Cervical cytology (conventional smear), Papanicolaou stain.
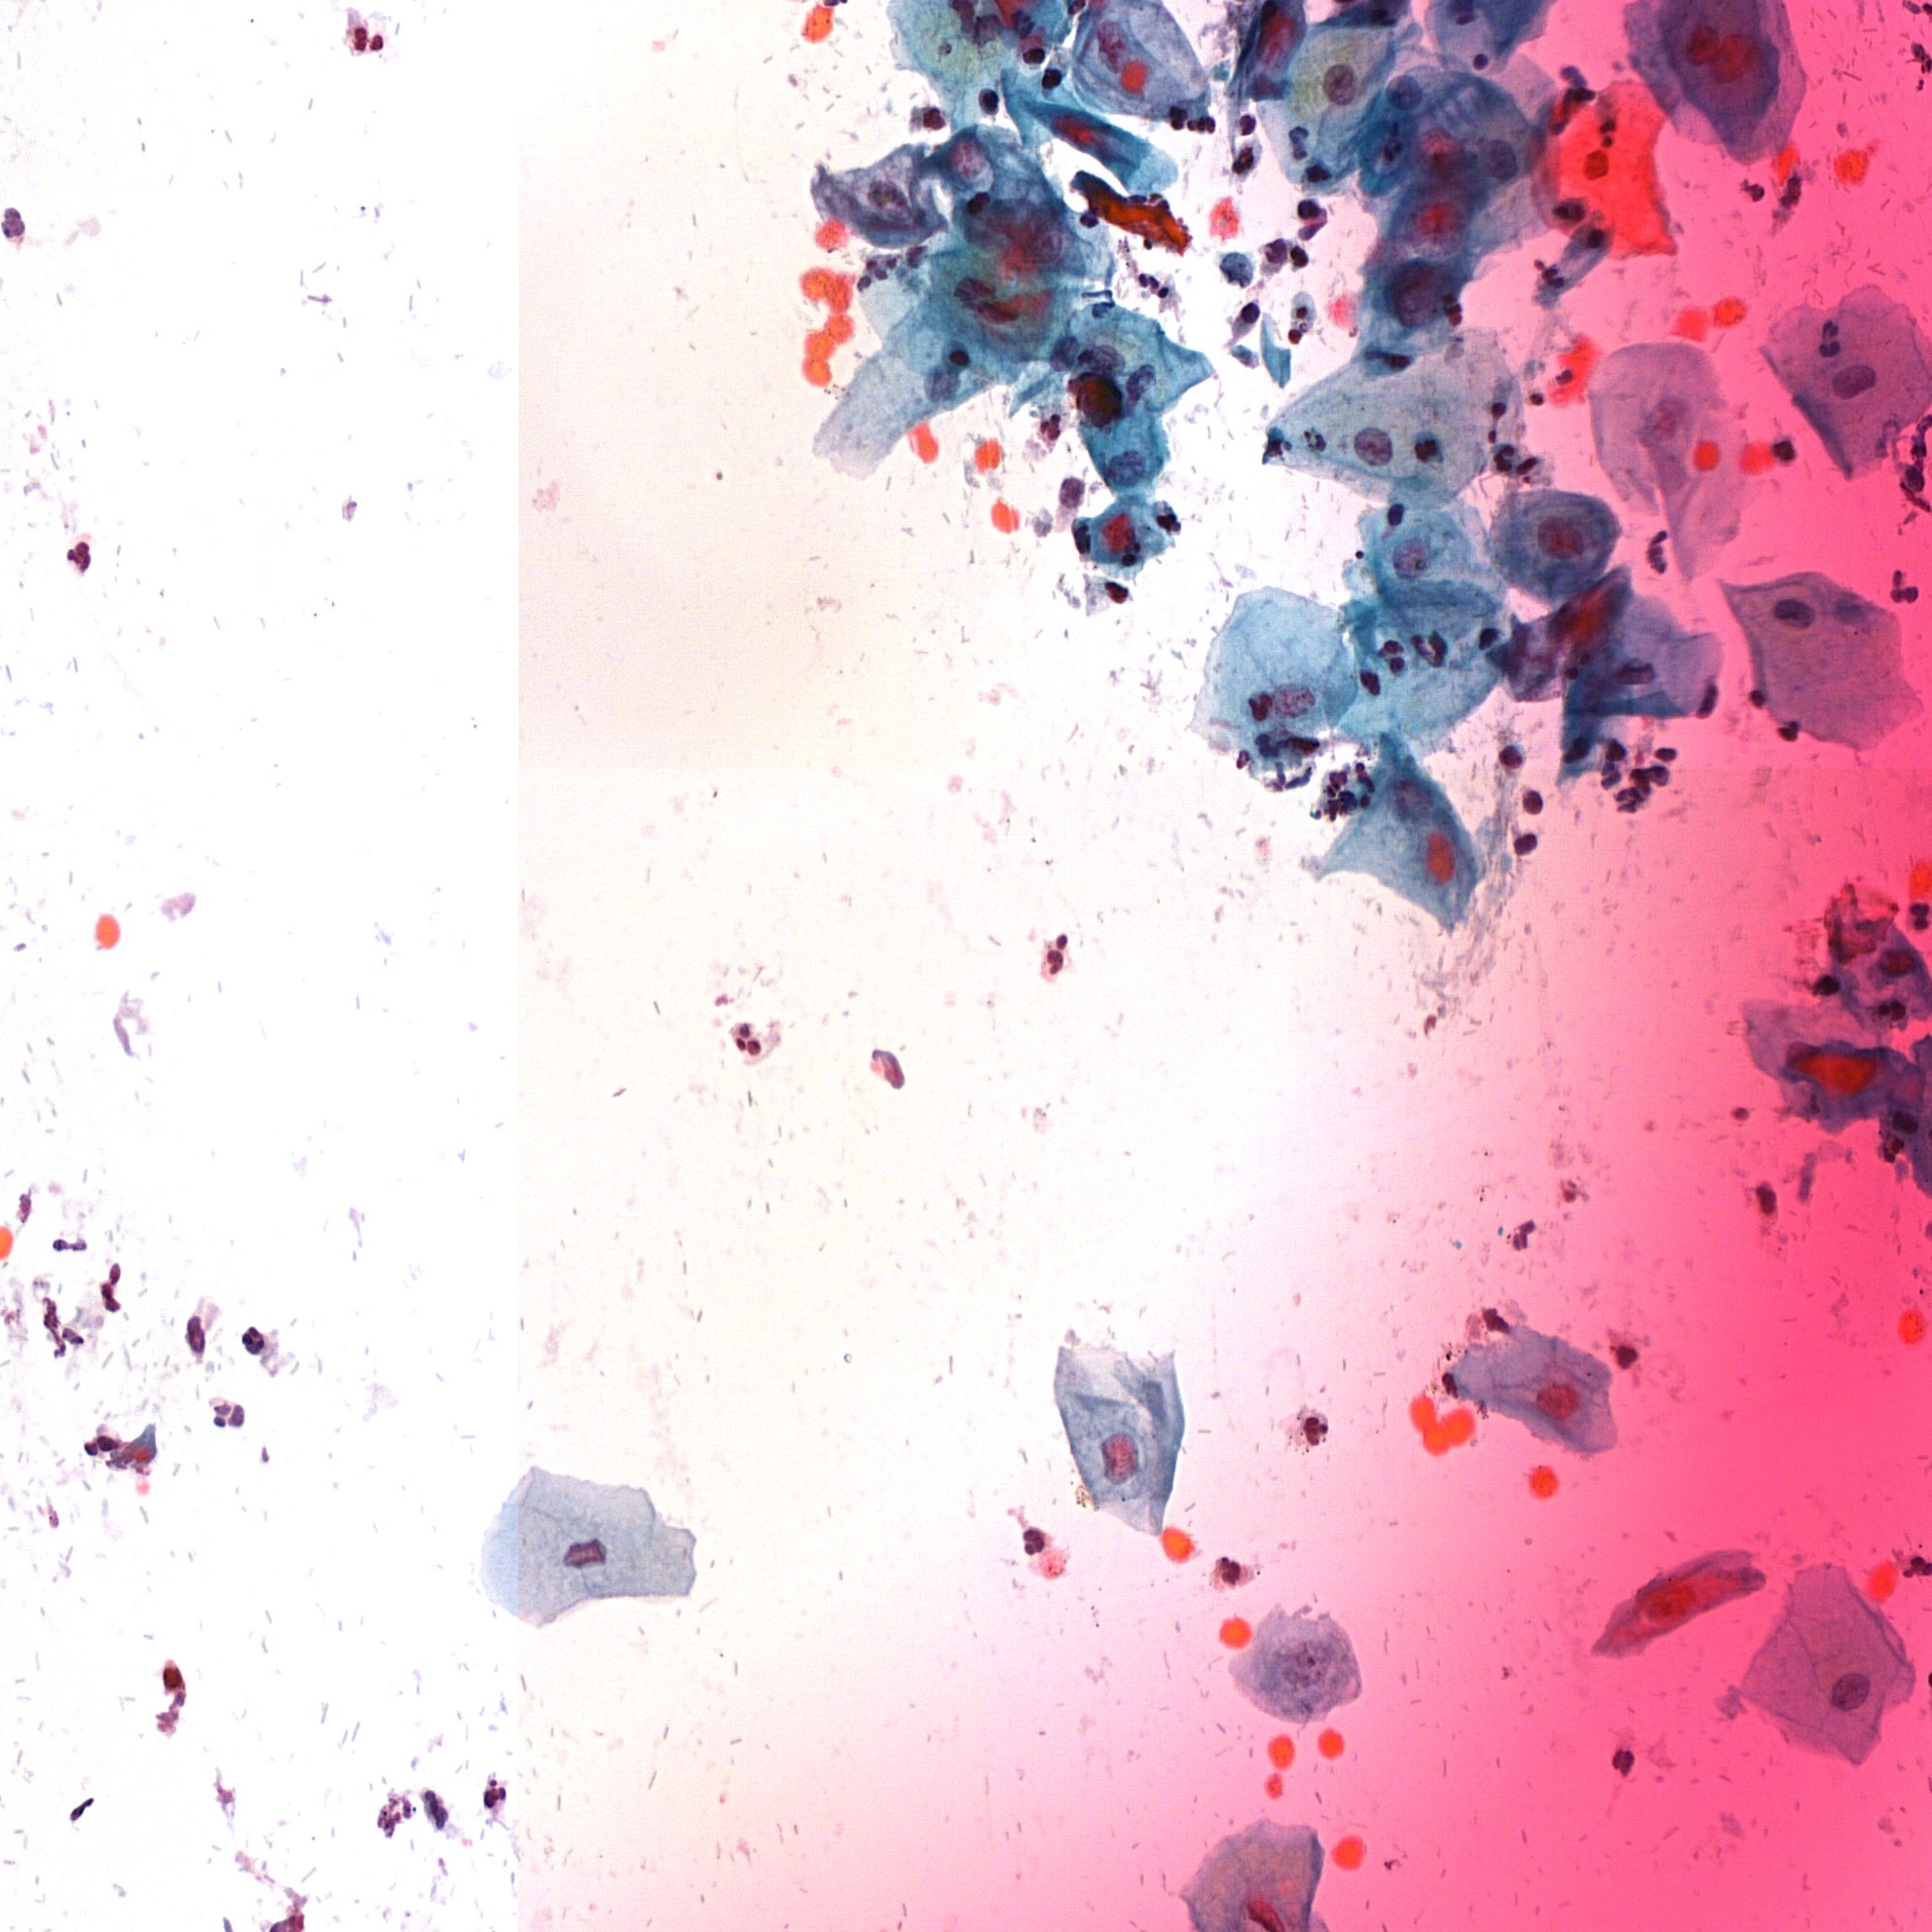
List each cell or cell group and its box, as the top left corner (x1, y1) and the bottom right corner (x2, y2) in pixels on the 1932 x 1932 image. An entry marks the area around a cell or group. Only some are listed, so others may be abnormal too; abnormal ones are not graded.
Epithelial cell abnormality at x1=802, y1=0, x2=1295, y2=214
Negative for intraepithelial lesion or malignancy (NILM) at x1=1185, y1=249, x2=1567, y2=600
Negative for intraepithelial lesion or malignancy (NILM) at x1=968, y1=1268, x2=1273, y2=1613